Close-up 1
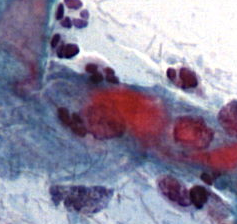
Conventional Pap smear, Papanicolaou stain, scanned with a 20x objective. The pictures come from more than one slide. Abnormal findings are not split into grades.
Screening result: no epithelial abnormality (NILM)
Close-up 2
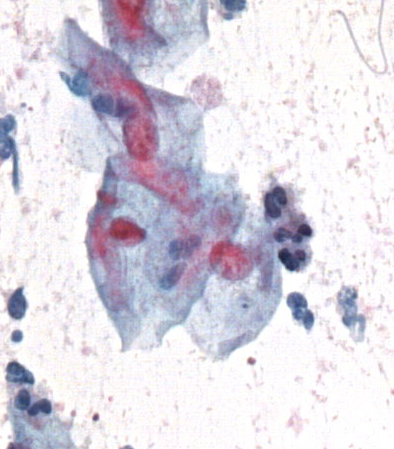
Screening result: unsuitable for assessment
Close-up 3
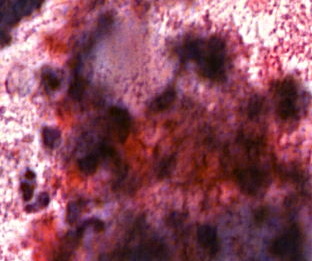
Screening result: unsuitable for assessment